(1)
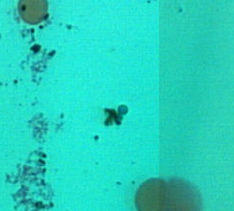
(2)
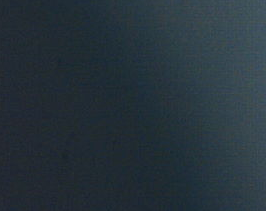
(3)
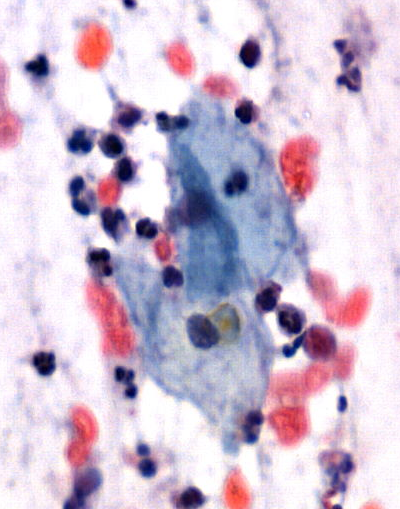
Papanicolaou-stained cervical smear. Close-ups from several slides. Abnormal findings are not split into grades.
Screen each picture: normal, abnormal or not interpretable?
Image 1: unsuitable for assessment
Image 2: unsuitable for assessment
Image 3: normal, NILM